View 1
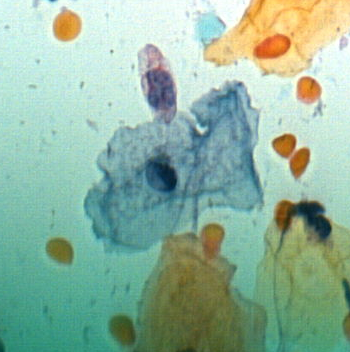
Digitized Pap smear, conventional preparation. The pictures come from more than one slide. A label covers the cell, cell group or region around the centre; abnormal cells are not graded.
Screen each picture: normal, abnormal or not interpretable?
Read as normal, NILM.
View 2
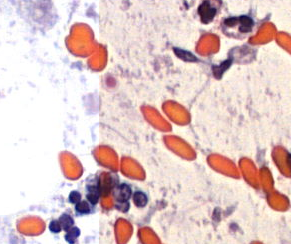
Seen here: not interpretable.
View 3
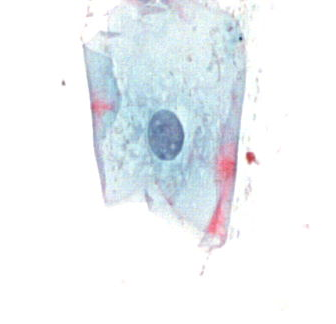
Normal, NILM.
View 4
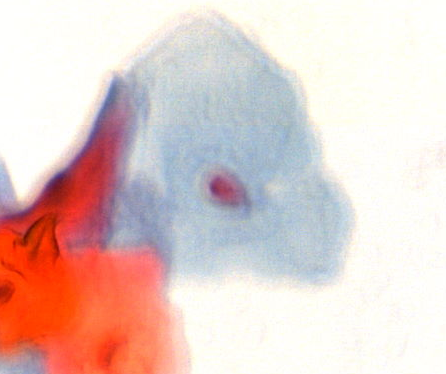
Interpretation: not interpretable.
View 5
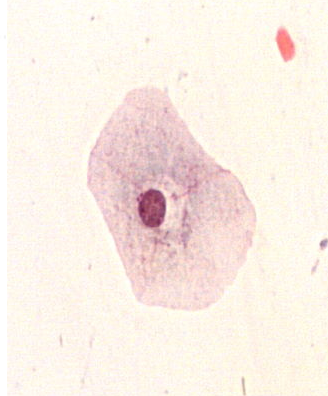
Read as normal, NILM.
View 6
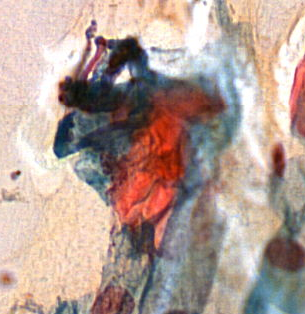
Seen here: not interpretable.
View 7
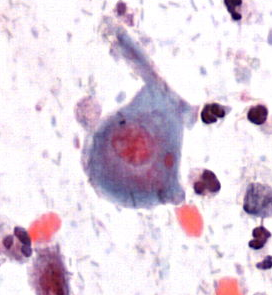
Normal, NILM.
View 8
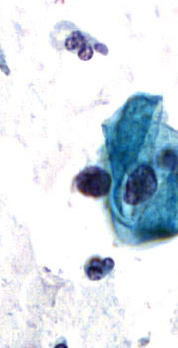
Seen here: normal, NILM.